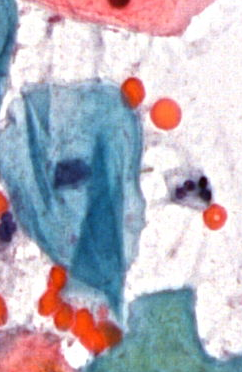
Cervical cytology (conventional smear), Papanicolaou stain.
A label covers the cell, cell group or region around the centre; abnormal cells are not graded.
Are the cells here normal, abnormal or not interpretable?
Seen here: normal, NILM.